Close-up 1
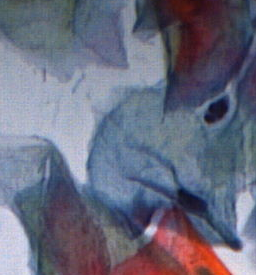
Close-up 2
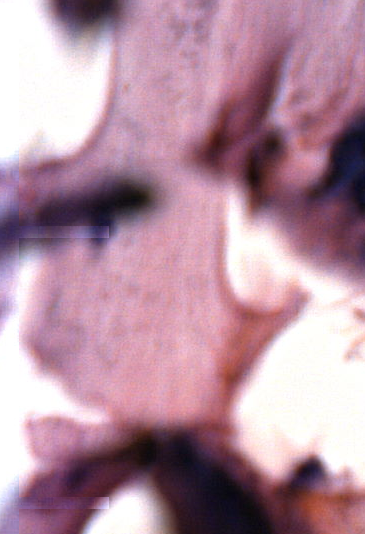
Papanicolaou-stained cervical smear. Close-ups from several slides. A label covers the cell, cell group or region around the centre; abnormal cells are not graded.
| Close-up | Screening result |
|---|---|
| 1 | unsuitable for assessment |
| 2 | unsuitable for assessment |